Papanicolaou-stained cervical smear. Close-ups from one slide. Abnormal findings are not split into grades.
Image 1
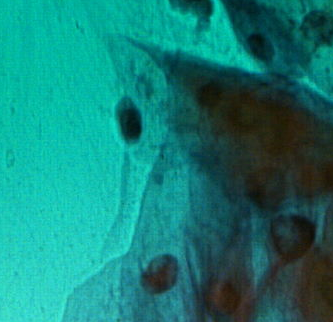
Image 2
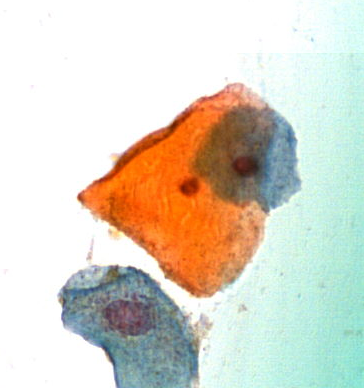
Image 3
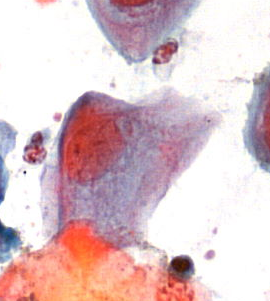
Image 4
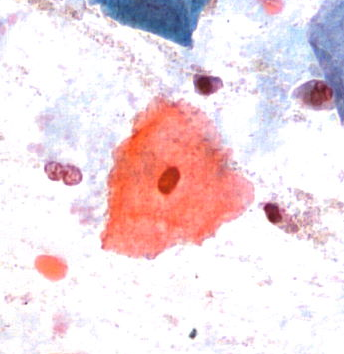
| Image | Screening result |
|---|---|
| 1 | normal, NILM |
| 2 | abnormal cells (epithelial cell abnormality) |
| 3 | abnormal cells (epithelial cell abnormality) |
| 4 | normal, NILM |